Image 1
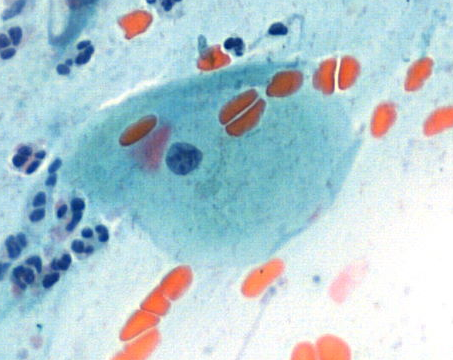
Conventional Pap smear, Papanicolaou stain, scanned with a 20x objective.
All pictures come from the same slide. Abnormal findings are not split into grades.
Screening result: no epithelial abnormality (NILM)
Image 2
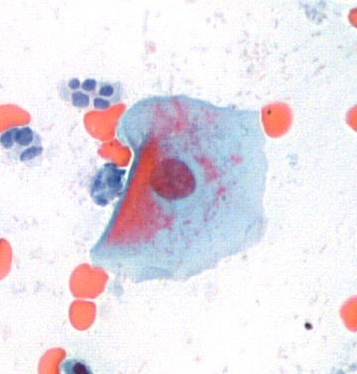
Screening result: epithelial cell abnormality
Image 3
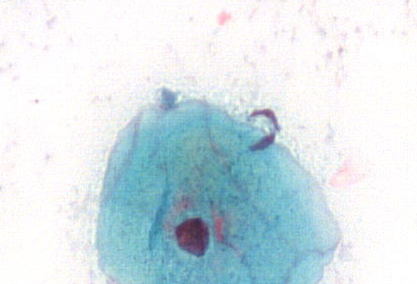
Screening result: no epithelial abnormality (NILM)
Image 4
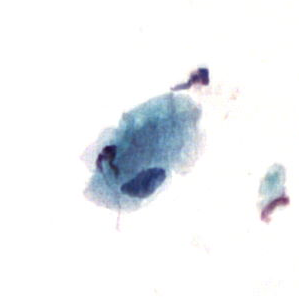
Screening result: epithelial cell abnormality